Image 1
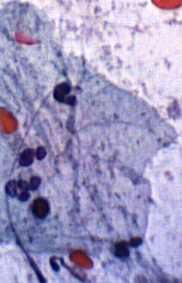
Digitized Pap smear, conventional preparation.
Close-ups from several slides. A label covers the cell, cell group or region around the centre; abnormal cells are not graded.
Screening result: not interpretable
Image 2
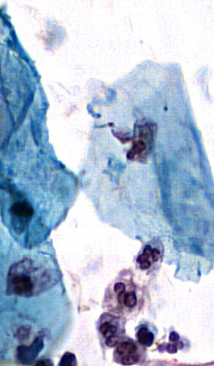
Screening result: normal cells (NILM)
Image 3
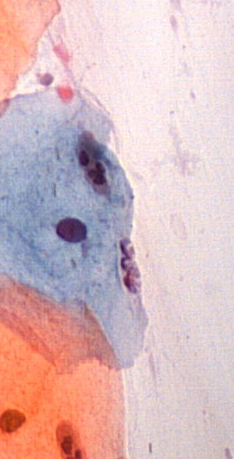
Screening result: normal cells (NILM)
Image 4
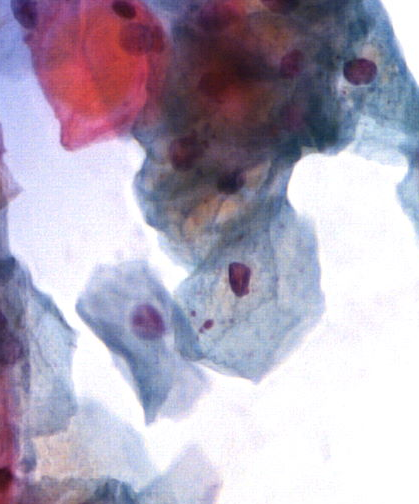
Screening result: normal cells (NILM)
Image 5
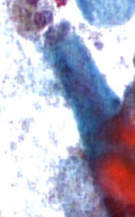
Screening result: not interpretable